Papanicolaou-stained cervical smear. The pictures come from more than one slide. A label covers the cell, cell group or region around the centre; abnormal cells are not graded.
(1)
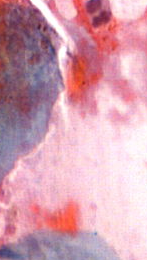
Screening result: not interpretable
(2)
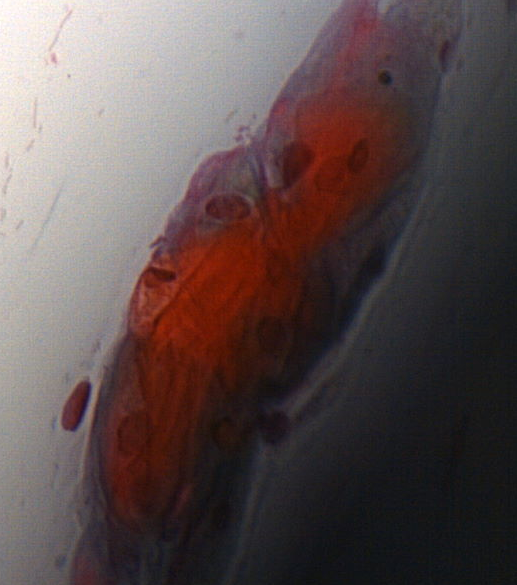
Screening result: normal cells (NILM)
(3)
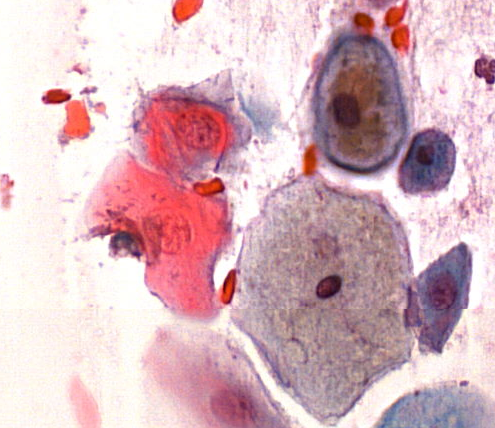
Screening result: abnormal epithelial cells
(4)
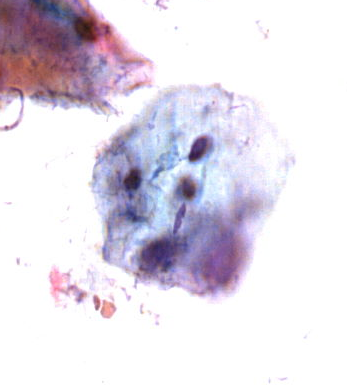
Screening result: normal cells (NILM)
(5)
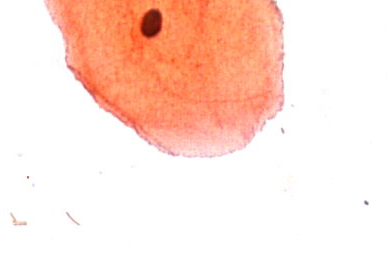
Screening result: normal cells (NILM)